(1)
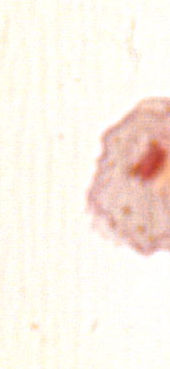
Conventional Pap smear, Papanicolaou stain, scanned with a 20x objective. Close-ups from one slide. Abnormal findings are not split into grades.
Read as not interpretable.
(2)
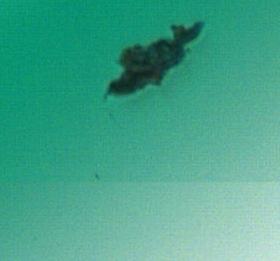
Seen here: not interpretable.
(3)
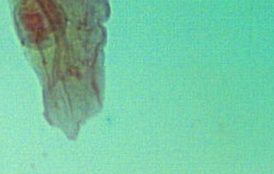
Seen here: not interpretable.